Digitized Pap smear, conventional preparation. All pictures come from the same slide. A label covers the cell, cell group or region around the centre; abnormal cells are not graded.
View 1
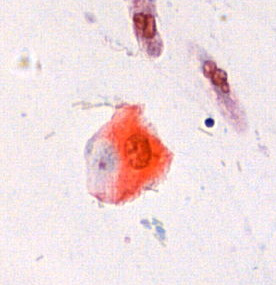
{"screening_result": "normal cells (NILM)"}
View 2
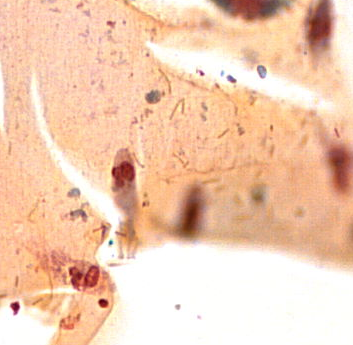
{"screening_result": "not interpretable"}
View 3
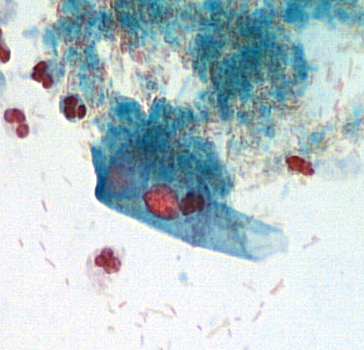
{"screening_result": "abnormal cells (epithelial cell abnormality)"}
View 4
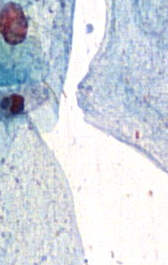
{"screening_result": "normal cells (NILM)"}
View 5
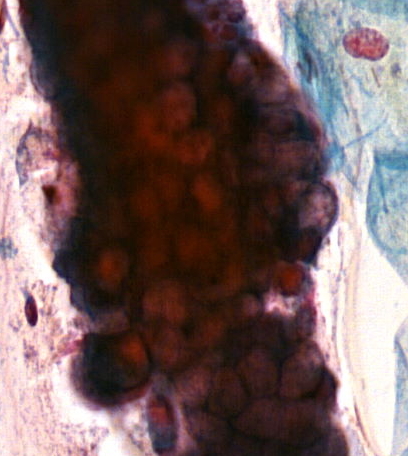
{"screening_result": "normal cells (NILM)"}
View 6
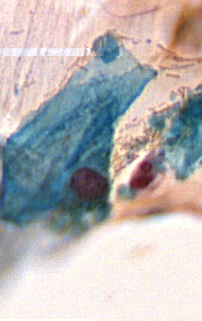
{"screening_result": "normal cells (NILM)"}
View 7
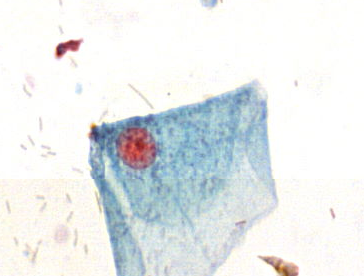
{"screening_result": "normal cells (NILM)"}
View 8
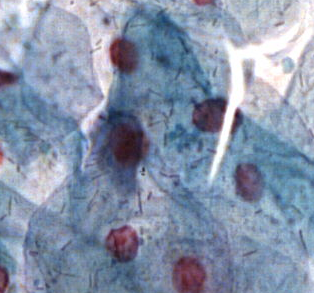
{"screening_result": "normal cells (NILM)"}